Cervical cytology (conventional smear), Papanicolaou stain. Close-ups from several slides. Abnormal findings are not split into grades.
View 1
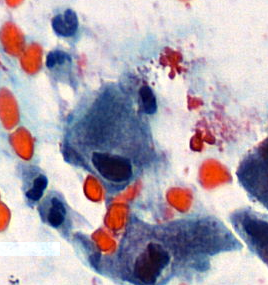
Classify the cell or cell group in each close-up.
Read as abnormal cells (epithelial cell abnormality).
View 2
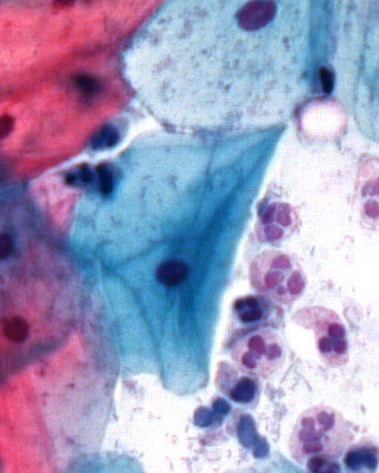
Read as normal cells (NILM).
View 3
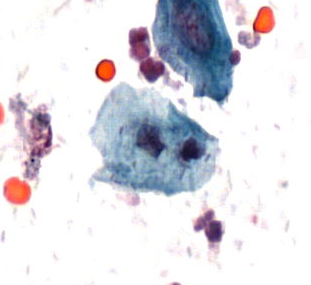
Interpretation: normal cells (NILM).
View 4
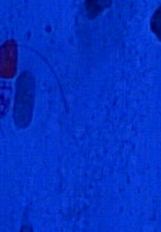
Interpretation: not interpretable.